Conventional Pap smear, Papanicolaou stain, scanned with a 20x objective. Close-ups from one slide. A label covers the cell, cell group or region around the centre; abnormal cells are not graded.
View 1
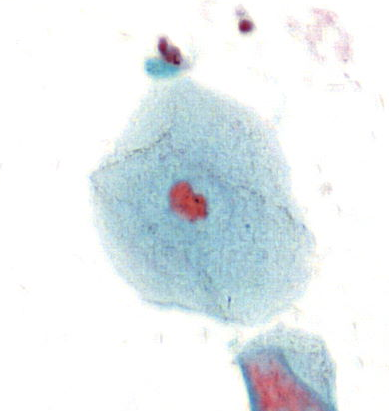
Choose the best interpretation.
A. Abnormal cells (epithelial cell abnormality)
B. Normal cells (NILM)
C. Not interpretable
B. Normal cells (NILM)
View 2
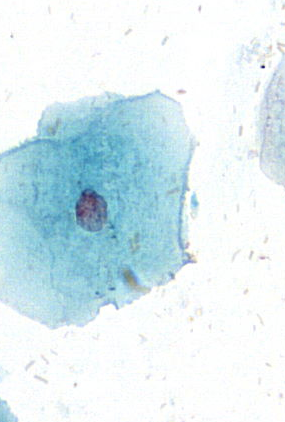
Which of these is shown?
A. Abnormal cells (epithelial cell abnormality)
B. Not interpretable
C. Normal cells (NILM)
C. Normal cells (NILM)